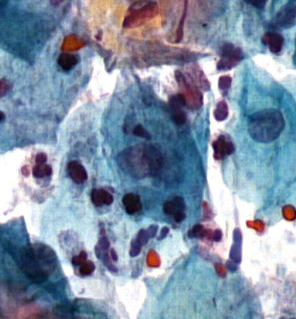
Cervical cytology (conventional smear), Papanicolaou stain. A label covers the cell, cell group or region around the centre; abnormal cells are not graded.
Screening result: abnormal epithelial cells